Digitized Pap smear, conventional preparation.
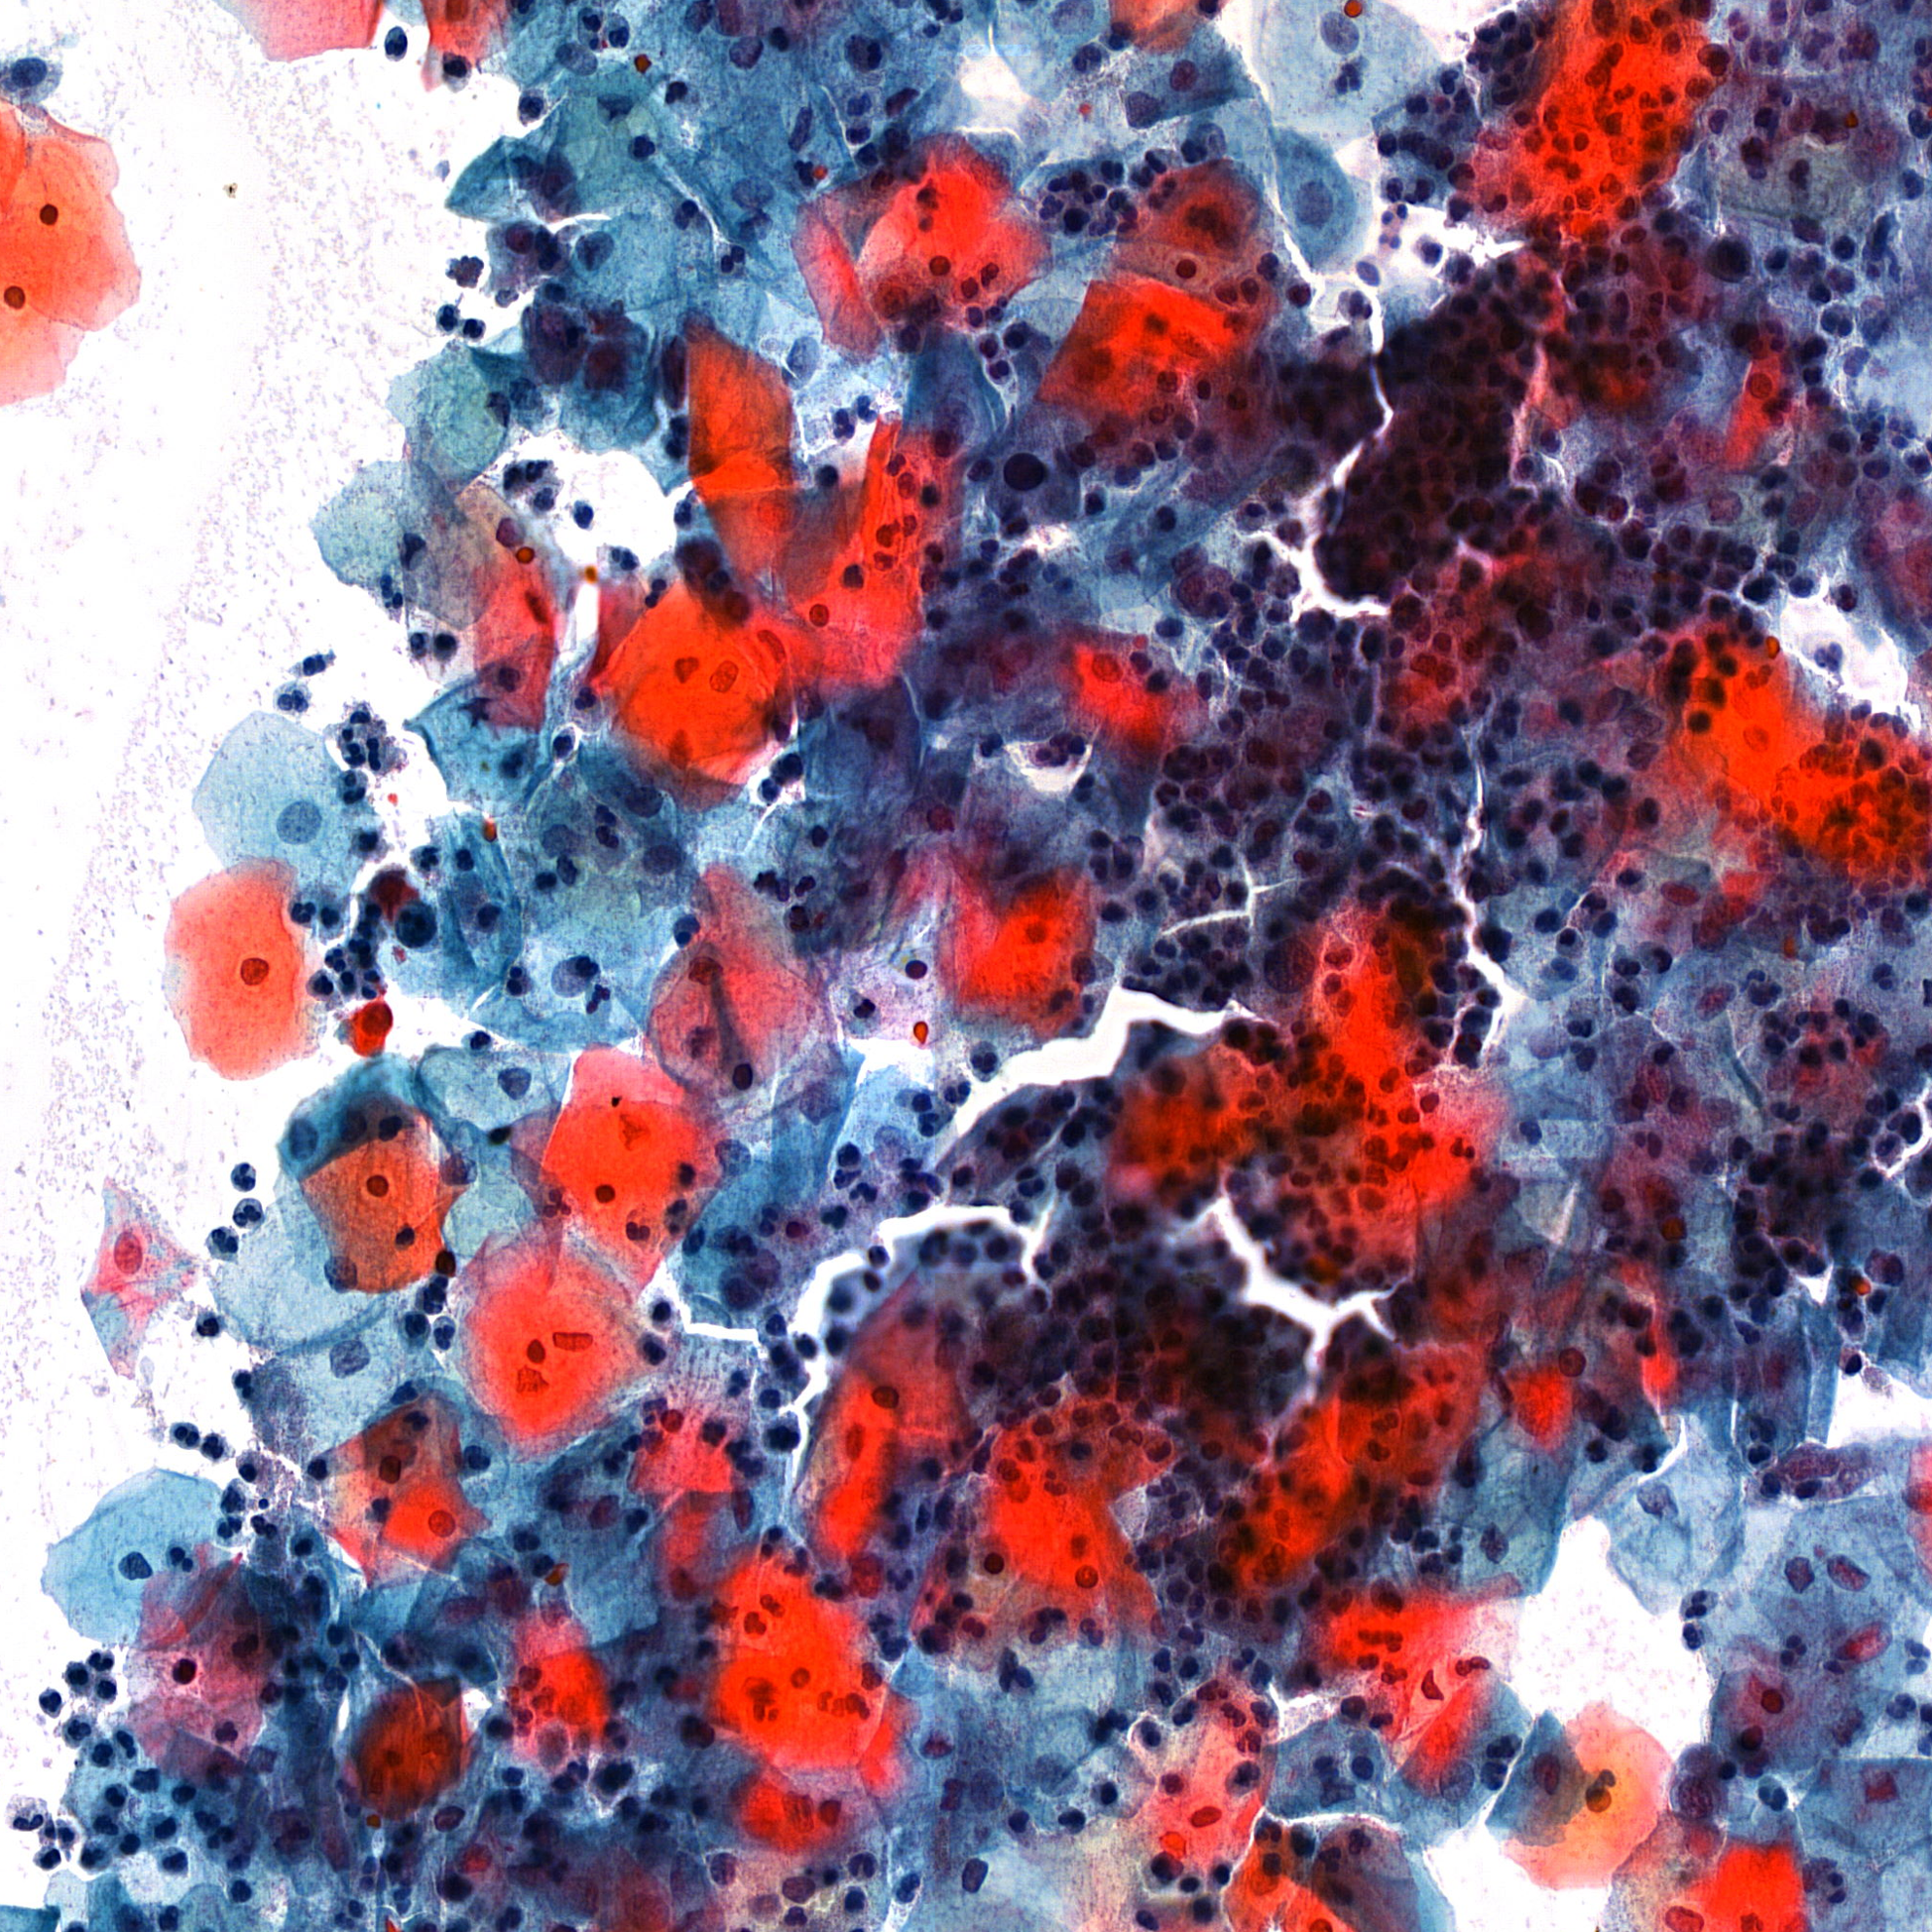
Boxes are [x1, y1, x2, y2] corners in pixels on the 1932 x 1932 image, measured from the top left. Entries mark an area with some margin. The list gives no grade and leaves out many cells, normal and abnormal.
Epithelial cell abnormality: [109, 629, 466, 969]; [76, 784, 419, 1169]
Normal, NILM: [780, 63, 1131, 411]; [0, 27, 230, 499]